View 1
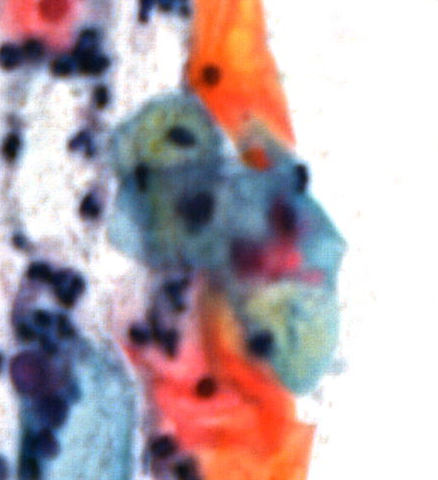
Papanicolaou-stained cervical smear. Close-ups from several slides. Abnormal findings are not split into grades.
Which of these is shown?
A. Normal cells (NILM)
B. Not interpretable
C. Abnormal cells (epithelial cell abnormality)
B. Not interpretable
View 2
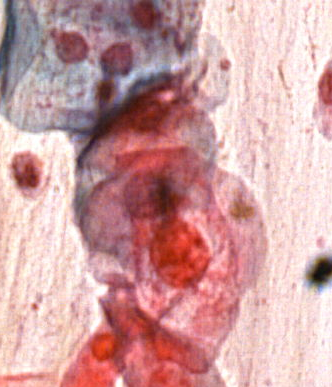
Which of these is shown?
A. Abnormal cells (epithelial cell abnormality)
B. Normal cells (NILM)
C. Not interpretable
A. Abnormal cells (epithelial cell abnormality)
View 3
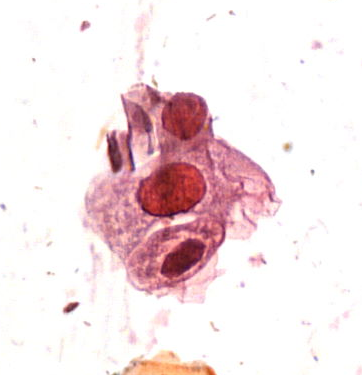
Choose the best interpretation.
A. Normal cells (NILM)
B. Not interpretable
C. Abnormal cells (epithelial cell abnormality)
C. Abnormal cells (epithelial cell abnormality)